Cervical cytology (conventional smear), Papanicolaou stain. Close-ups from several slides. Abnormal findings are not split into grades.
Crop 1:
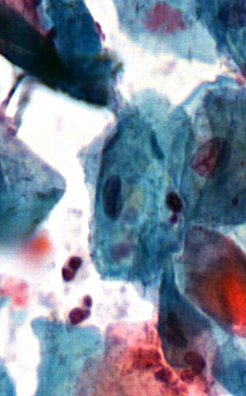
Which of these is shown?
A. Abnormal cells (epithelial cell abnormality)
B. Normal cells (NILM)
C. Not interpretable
A. Abnormal cells (epithelial cell abnormality)
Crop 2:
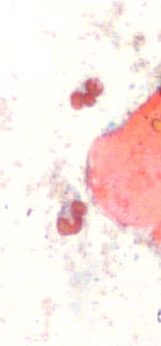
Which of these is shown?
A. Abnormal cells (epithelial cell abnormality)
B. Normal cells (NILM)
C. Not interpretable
C. Not interpretable